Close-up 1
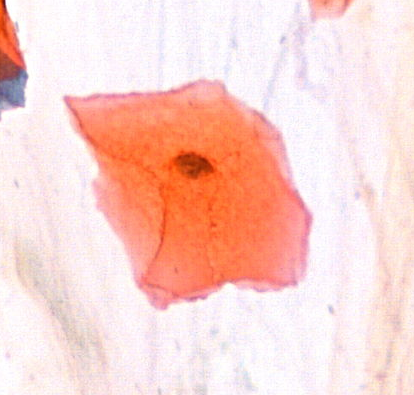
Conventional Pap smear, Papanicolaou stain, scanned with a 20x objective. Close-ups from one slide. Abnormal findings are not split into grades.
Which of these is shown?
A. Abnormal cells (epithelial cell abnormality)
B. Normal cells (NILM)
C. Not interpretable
B. Normal cells (NILM)
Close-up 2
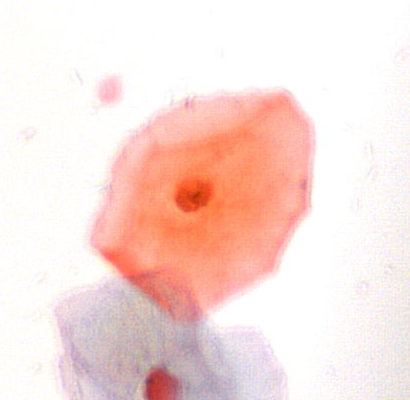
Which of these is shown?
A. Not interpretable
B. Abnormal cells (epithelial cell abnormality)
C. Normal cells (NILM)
C. Normal cells (NILM)